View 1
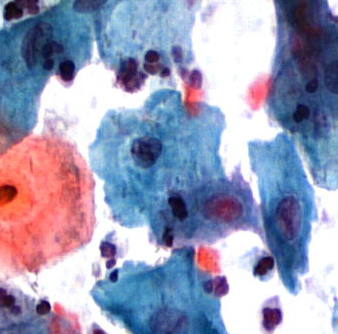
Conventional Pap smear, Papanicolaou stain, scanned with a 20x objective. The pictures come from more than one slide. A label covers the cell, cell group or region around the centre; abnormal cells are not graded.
{"screening_result": "normal cells (NILM)"}
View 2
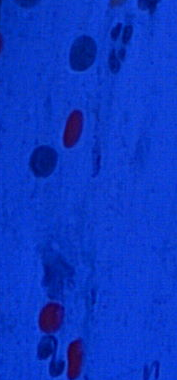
{"screening_result": "not interpretable"}
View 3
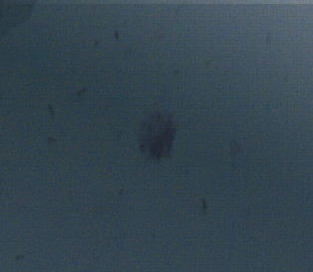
{"screening_result": "not interpretable"}
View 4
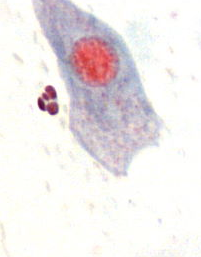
{"screening_result": "abnormal cells (epithelial cell abnormality)"}
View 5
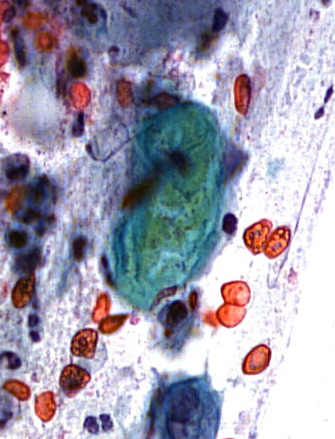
{"screening_result": "not interpretable"}